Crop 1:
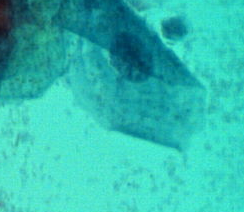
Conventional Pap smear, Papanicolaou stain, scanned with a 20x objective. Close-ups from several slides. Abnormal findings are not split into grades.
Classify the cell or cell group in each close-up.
Interpretation: abnormal cells (epithelial cell abnormality).
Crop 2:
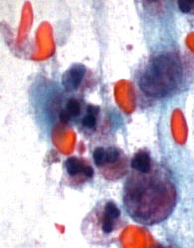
Seen here: abnormal cells (epithelial cell abnormality).
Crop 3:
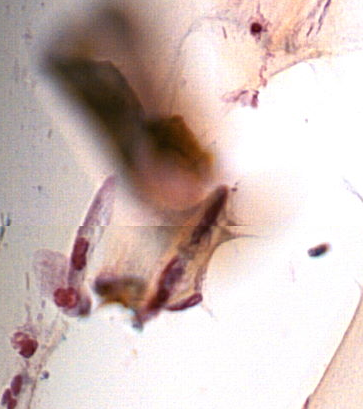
Read as unsuitable for assessment.
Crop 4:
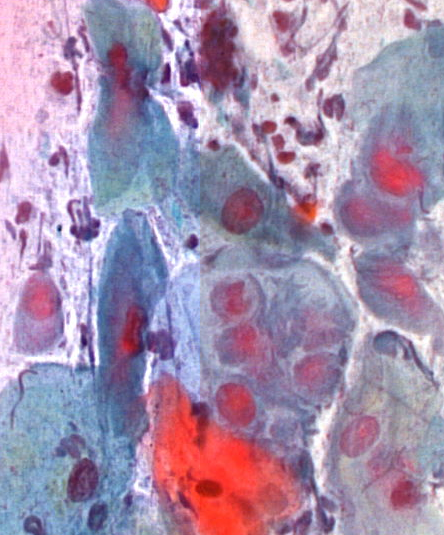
Classified as normal cells (NILM).
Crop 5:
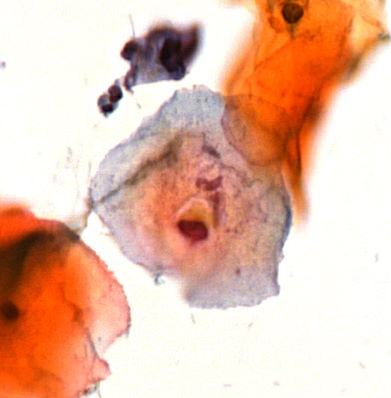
Seen here: normal cells (NILM).
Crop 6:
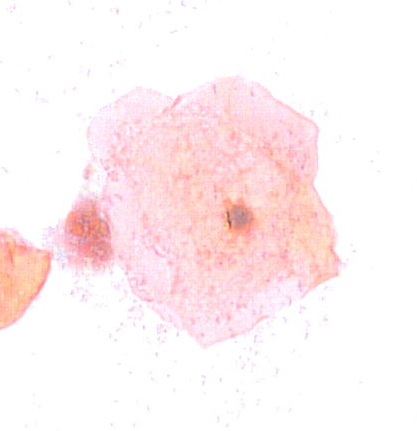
Interpretation: unsuitable for assessment.